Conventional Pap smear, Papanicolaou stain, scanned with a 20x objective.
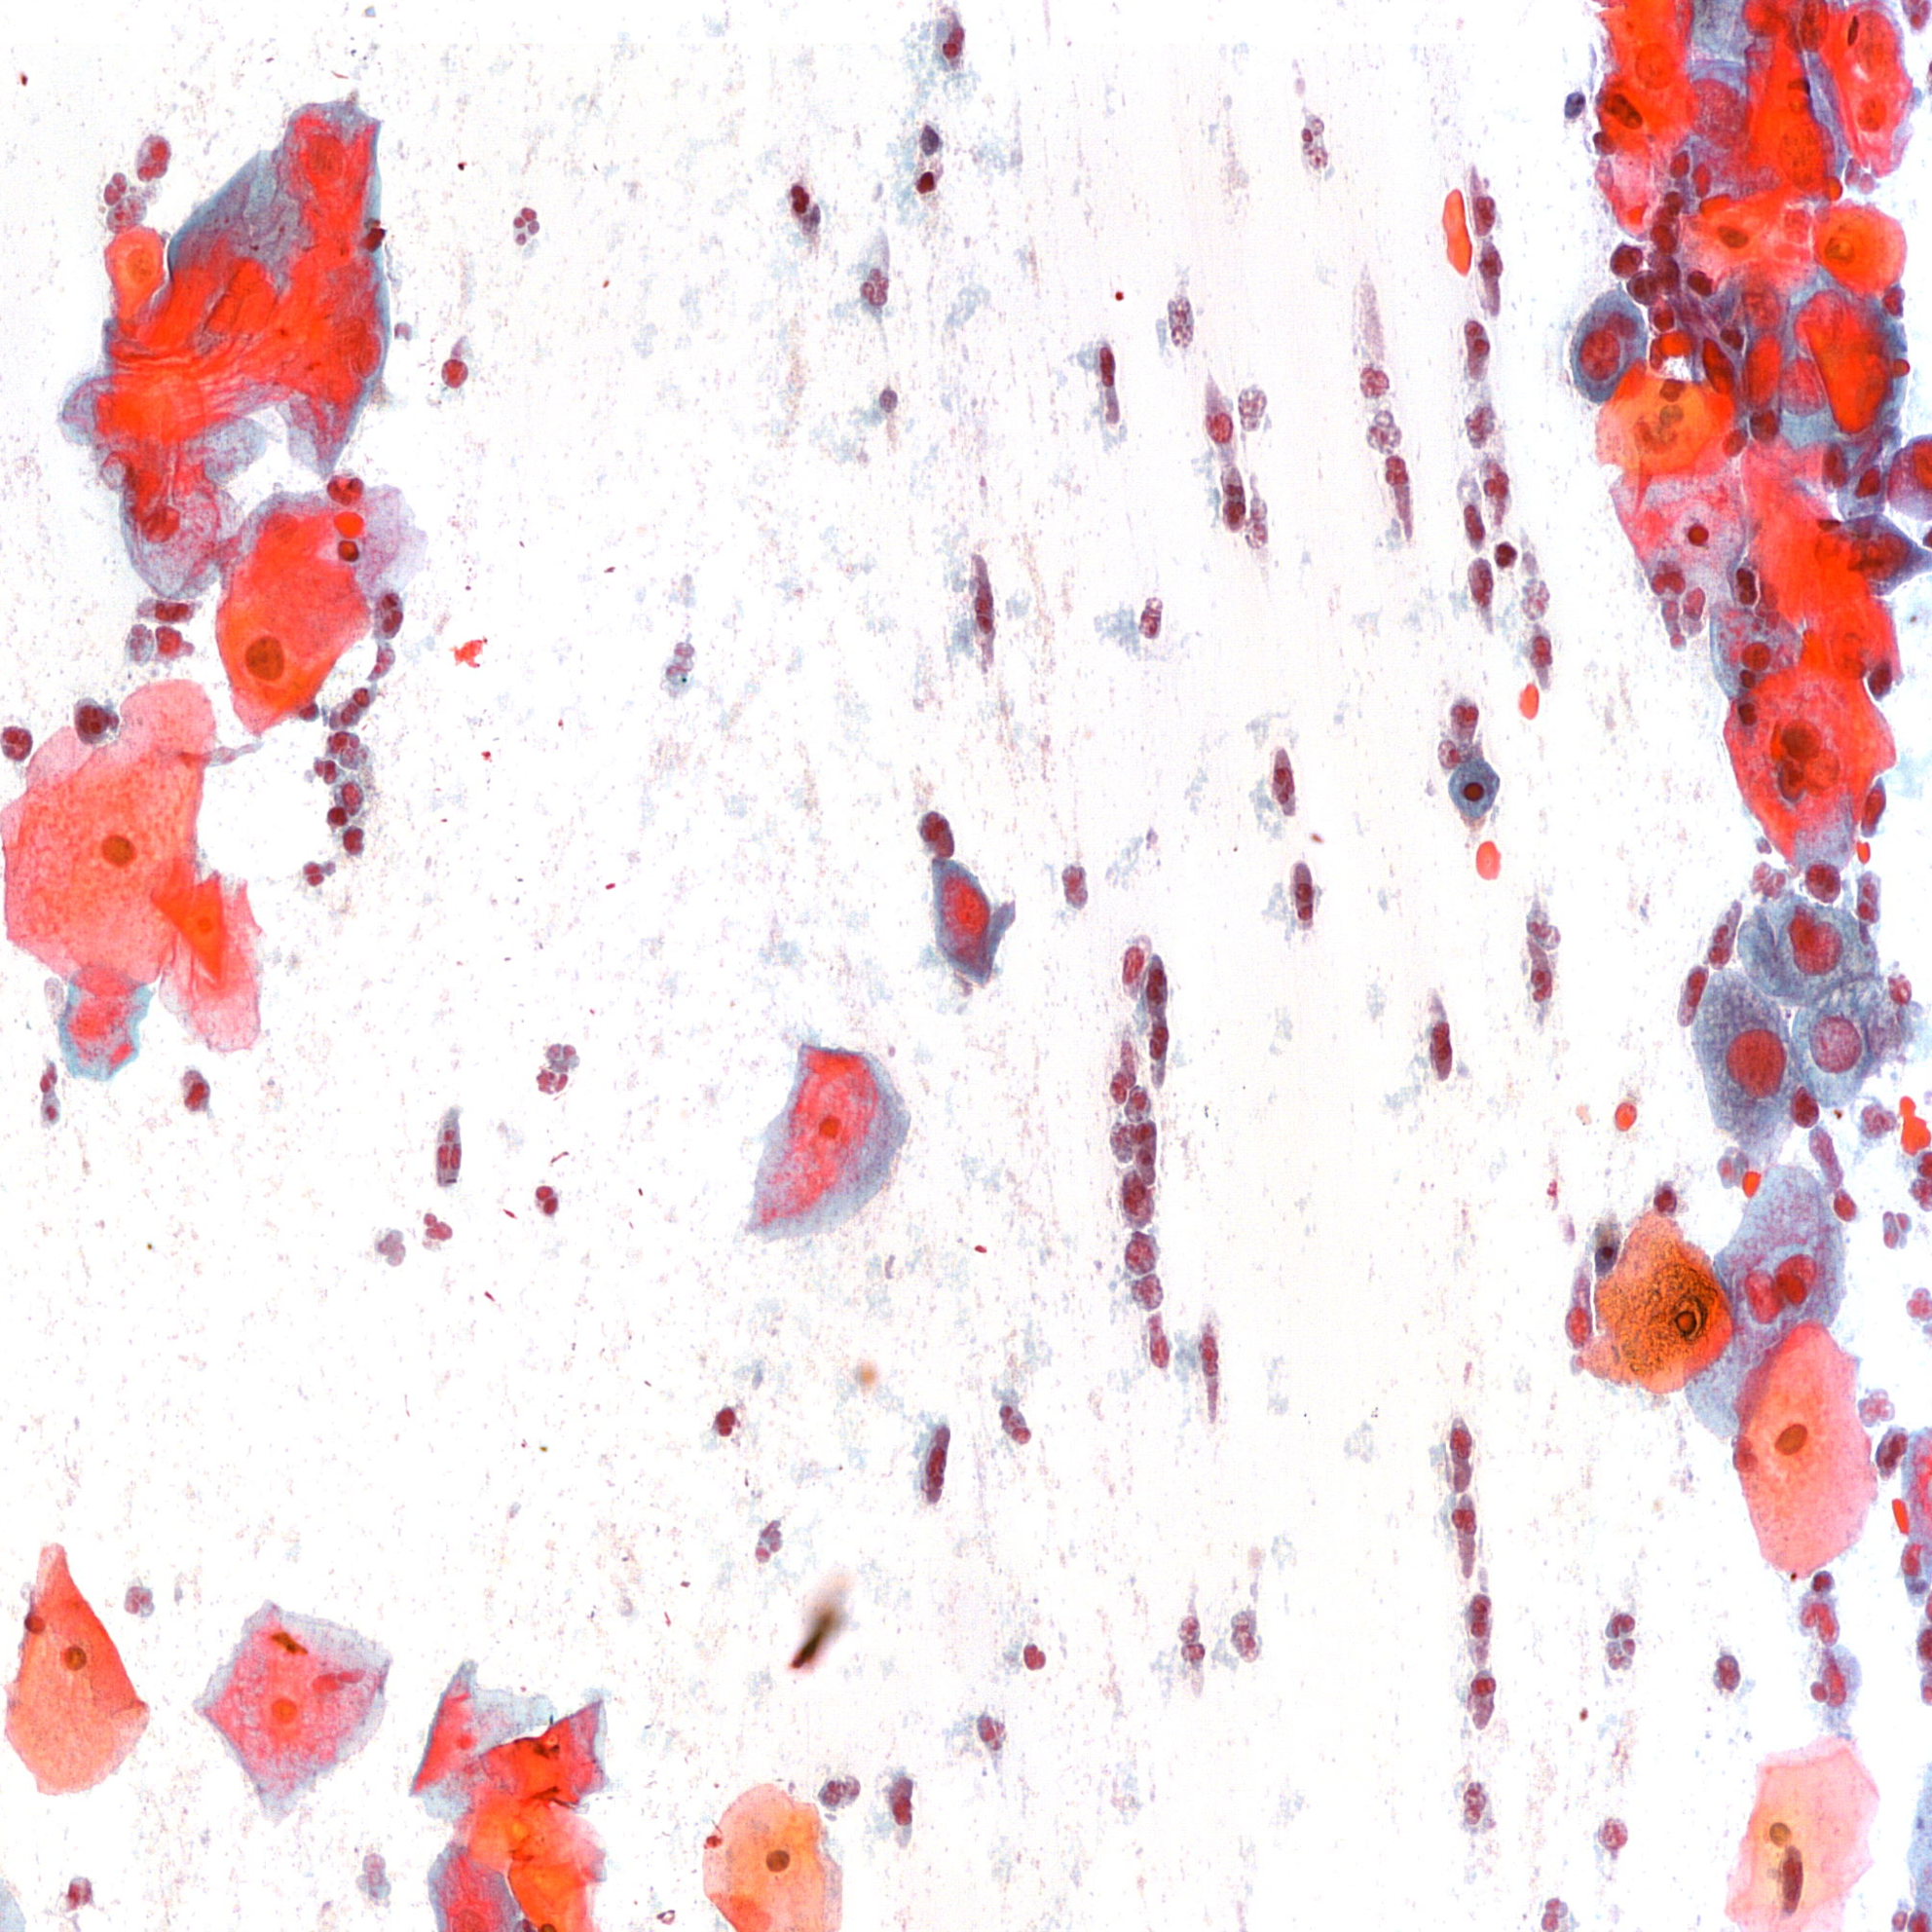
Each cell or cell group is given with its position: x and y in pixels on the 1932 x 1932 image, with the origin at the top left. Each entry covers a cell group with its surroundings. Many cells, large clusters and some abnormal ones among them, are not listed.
1. Normal, NILM: x=298, y=609
2. Epithelial cell abnormality: x=1896, y=1016
3. Epithelial cell abnormality: x=1775, y=1022
4. Normal, NILM: x=832, y=1123
5. Normal, NILM: x=79, y=1670
6. Normal, NILM: x=297, y=1698
7. Normal, NILM: x=1797, y=1810
8. Normal, NILM: x=770, y=1857